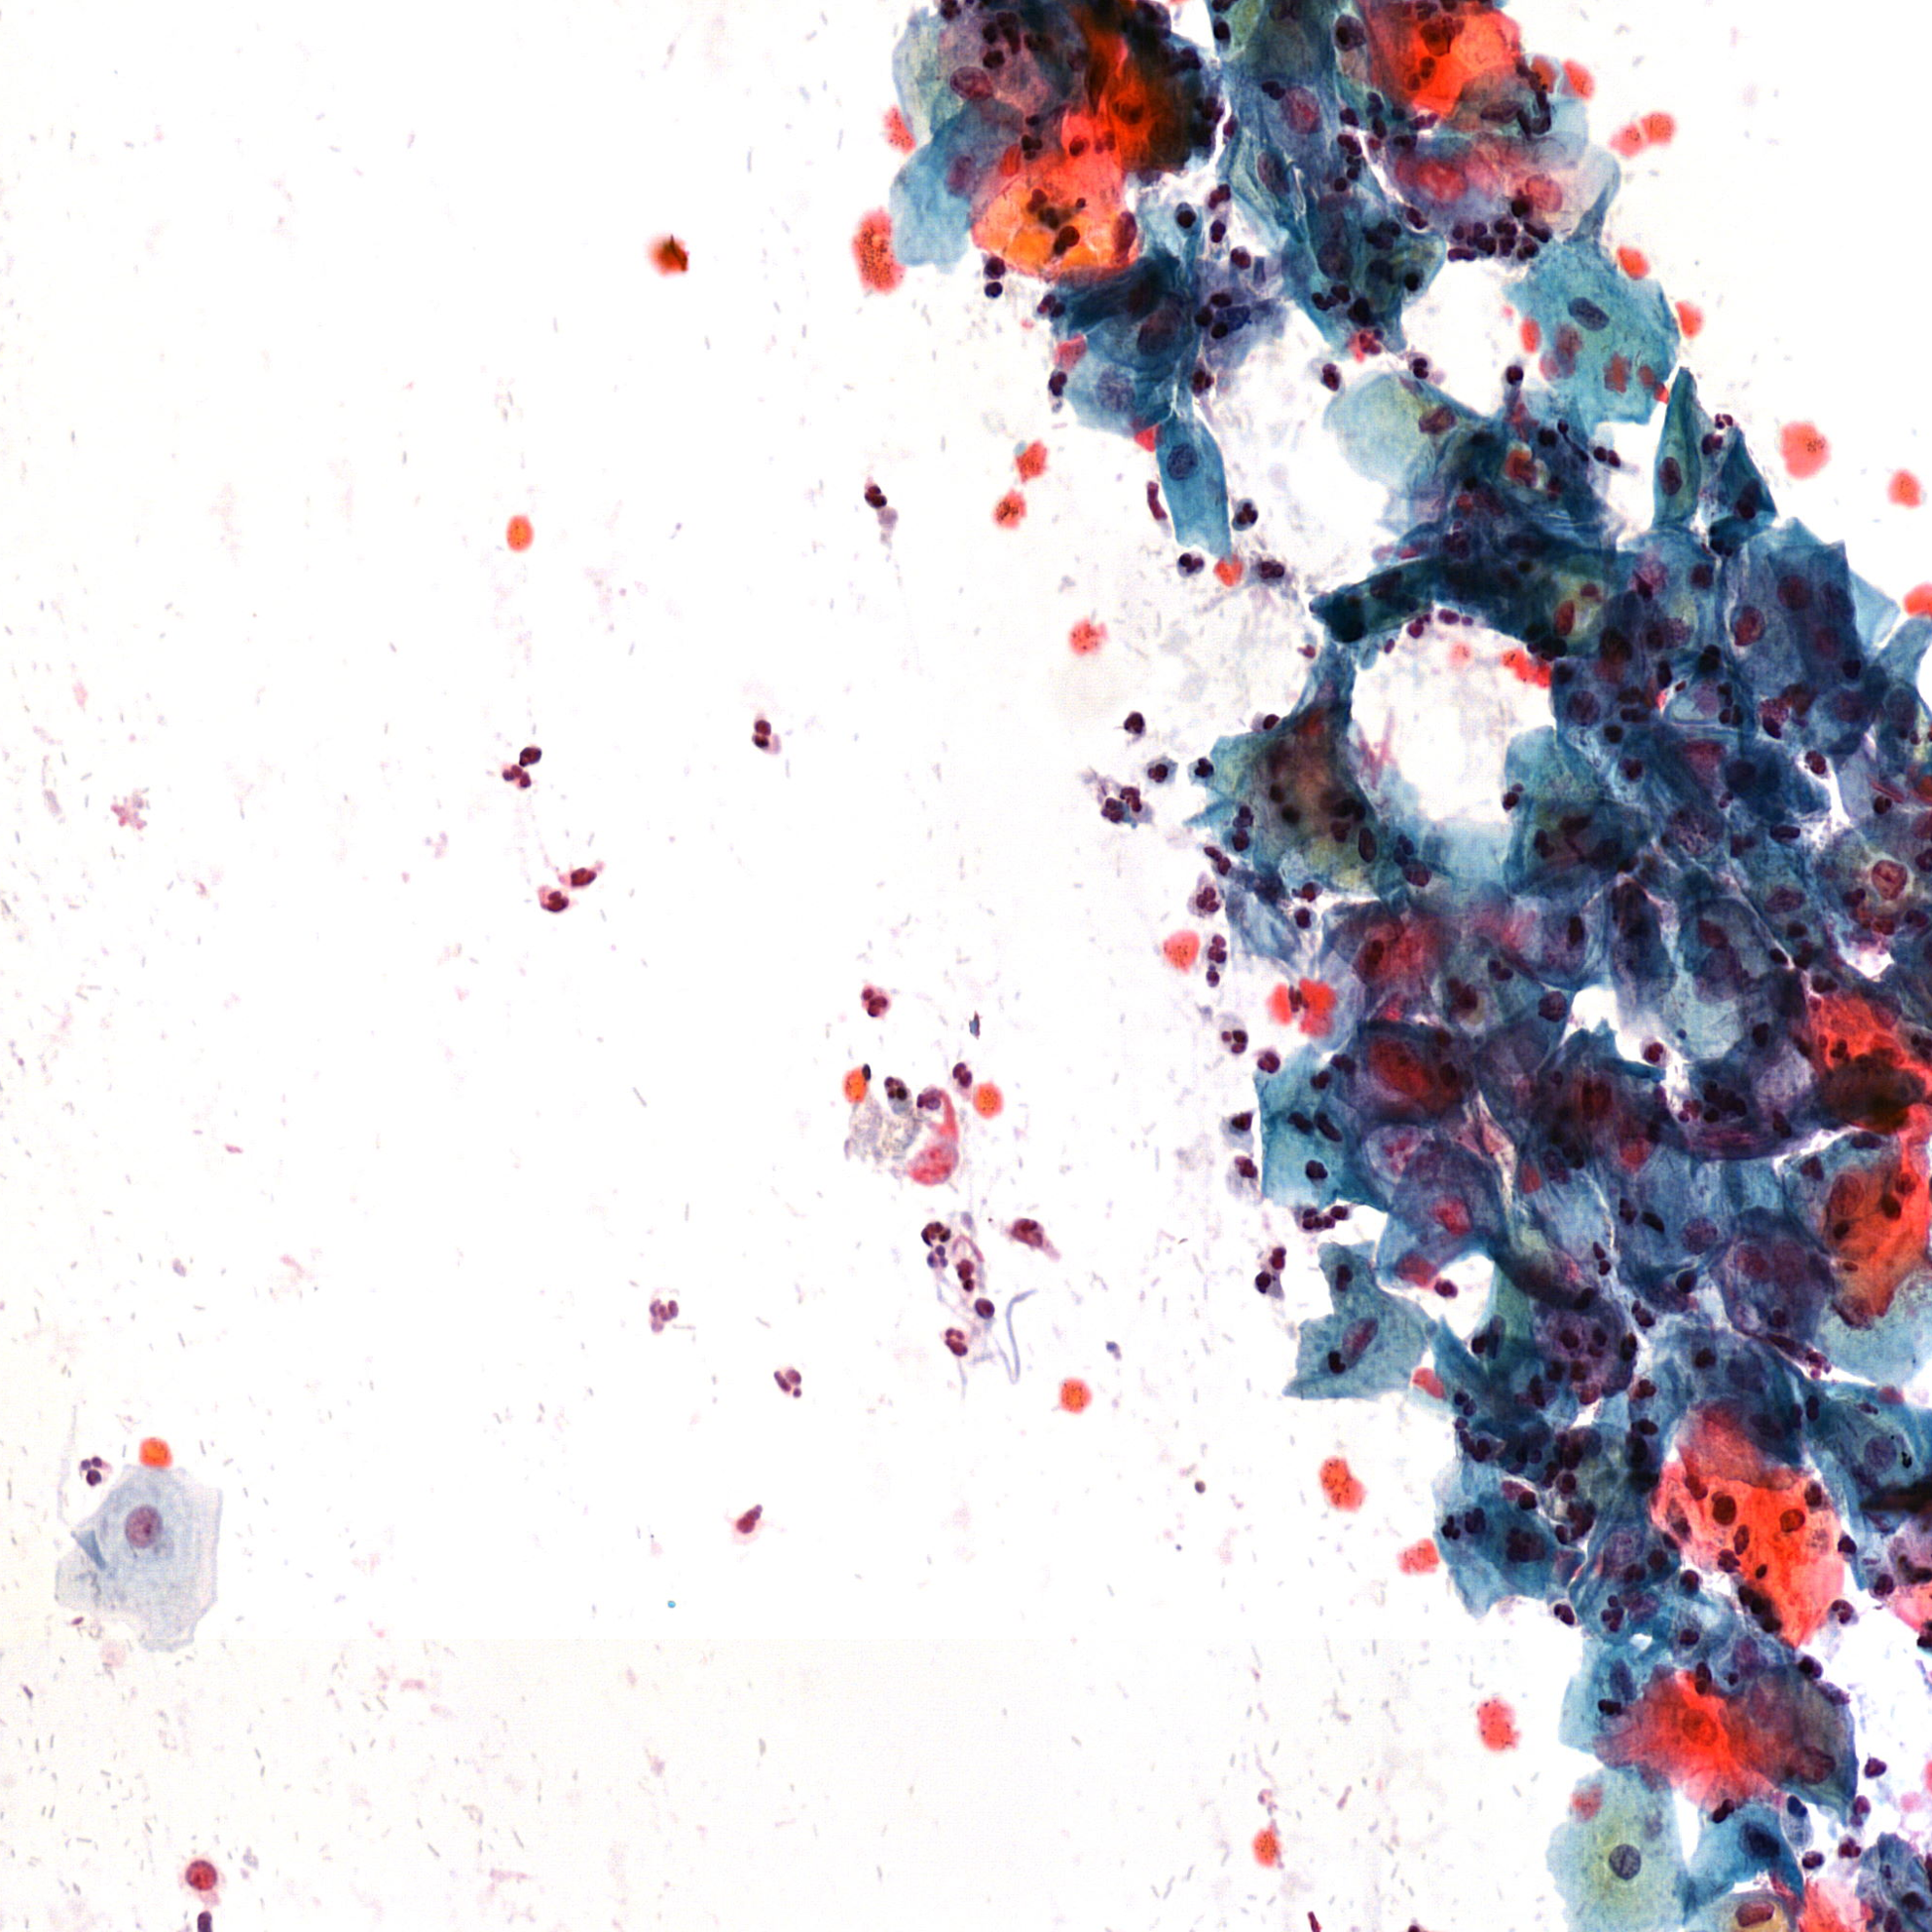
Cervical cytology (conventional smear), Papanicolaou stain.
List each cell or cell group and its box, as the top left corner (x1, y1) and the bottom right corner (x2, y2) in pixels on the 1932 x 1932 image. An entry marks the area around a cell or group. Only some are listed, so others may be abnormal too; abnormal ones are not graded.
Epithelial cell abnormality: x1=802, y1=0, x2=1157, y2=354; x1=1169, y1=968, x2=1497, y2=1295; x1=1202, y1=1179, x2=1529, y2=1489